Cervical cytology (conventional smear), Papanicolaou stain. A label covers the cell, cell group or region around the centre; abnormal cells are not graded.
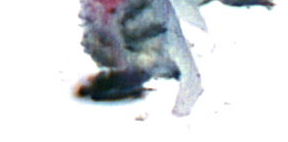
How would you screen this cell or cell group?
Read as unsuitable for assessment.